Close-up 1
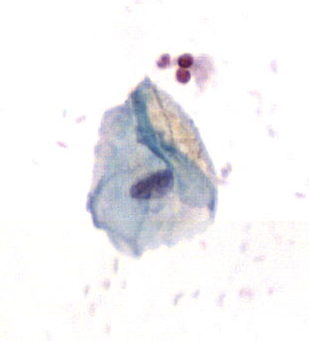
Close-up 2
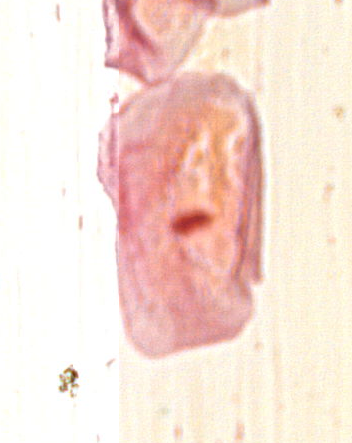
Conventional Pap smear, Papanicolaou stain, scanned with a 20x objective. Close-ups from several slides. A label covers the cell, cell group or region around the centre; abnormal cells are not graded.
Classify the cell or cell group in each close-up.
Close-up 1: negative for intraepithelial lesion or malignancy (NILM)
Close-up 2: unsuitable for assessment